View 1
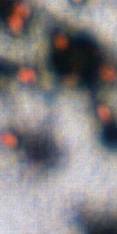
Conventional Pap smear, Papanicolaou stain, scanned with a 20x objective.
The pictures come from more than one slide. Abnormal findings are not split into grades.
Screening result: unsuitable for assessment
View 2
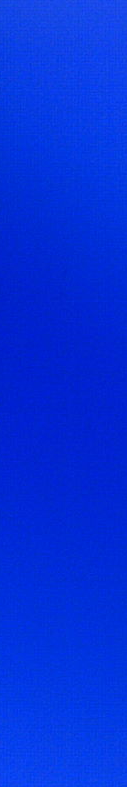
Screening result: unsuitable for assessment
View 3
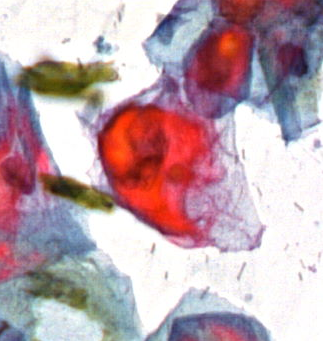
Screening result: unsuitable for assessment
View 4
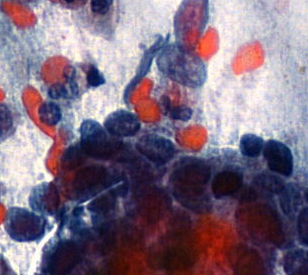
Screening result: abnormal cells (epithelial cell abnormality)
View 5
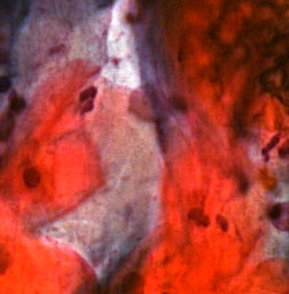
Screening result: negative for intraepithelial lesion or malignancy (NILM)